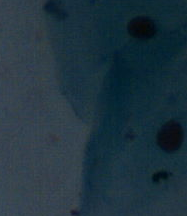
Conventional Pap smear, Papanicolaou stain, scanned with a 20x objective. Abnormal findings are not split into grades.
Read as unsuitable for assessment.